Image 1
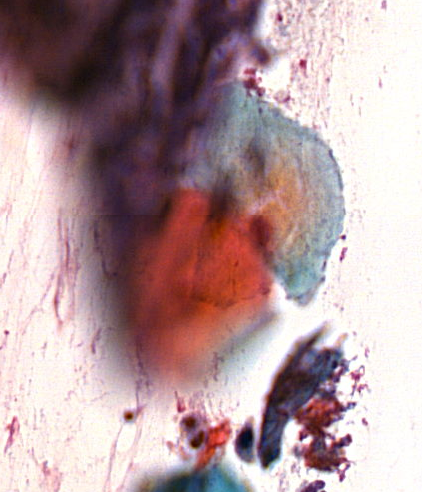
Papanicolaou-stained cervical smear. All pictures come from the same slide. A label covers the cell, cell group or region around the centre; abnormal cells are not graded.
Screening result: not suitable for evaluation
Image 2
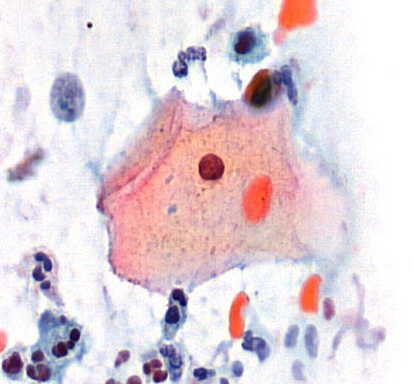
Screening result: normal cells (NILM)
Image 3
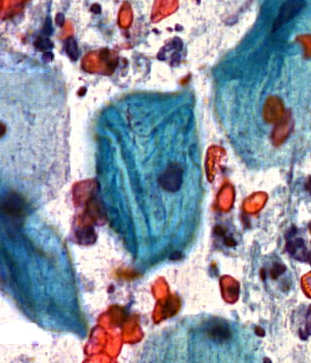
Screening result: normal cells (NILM)